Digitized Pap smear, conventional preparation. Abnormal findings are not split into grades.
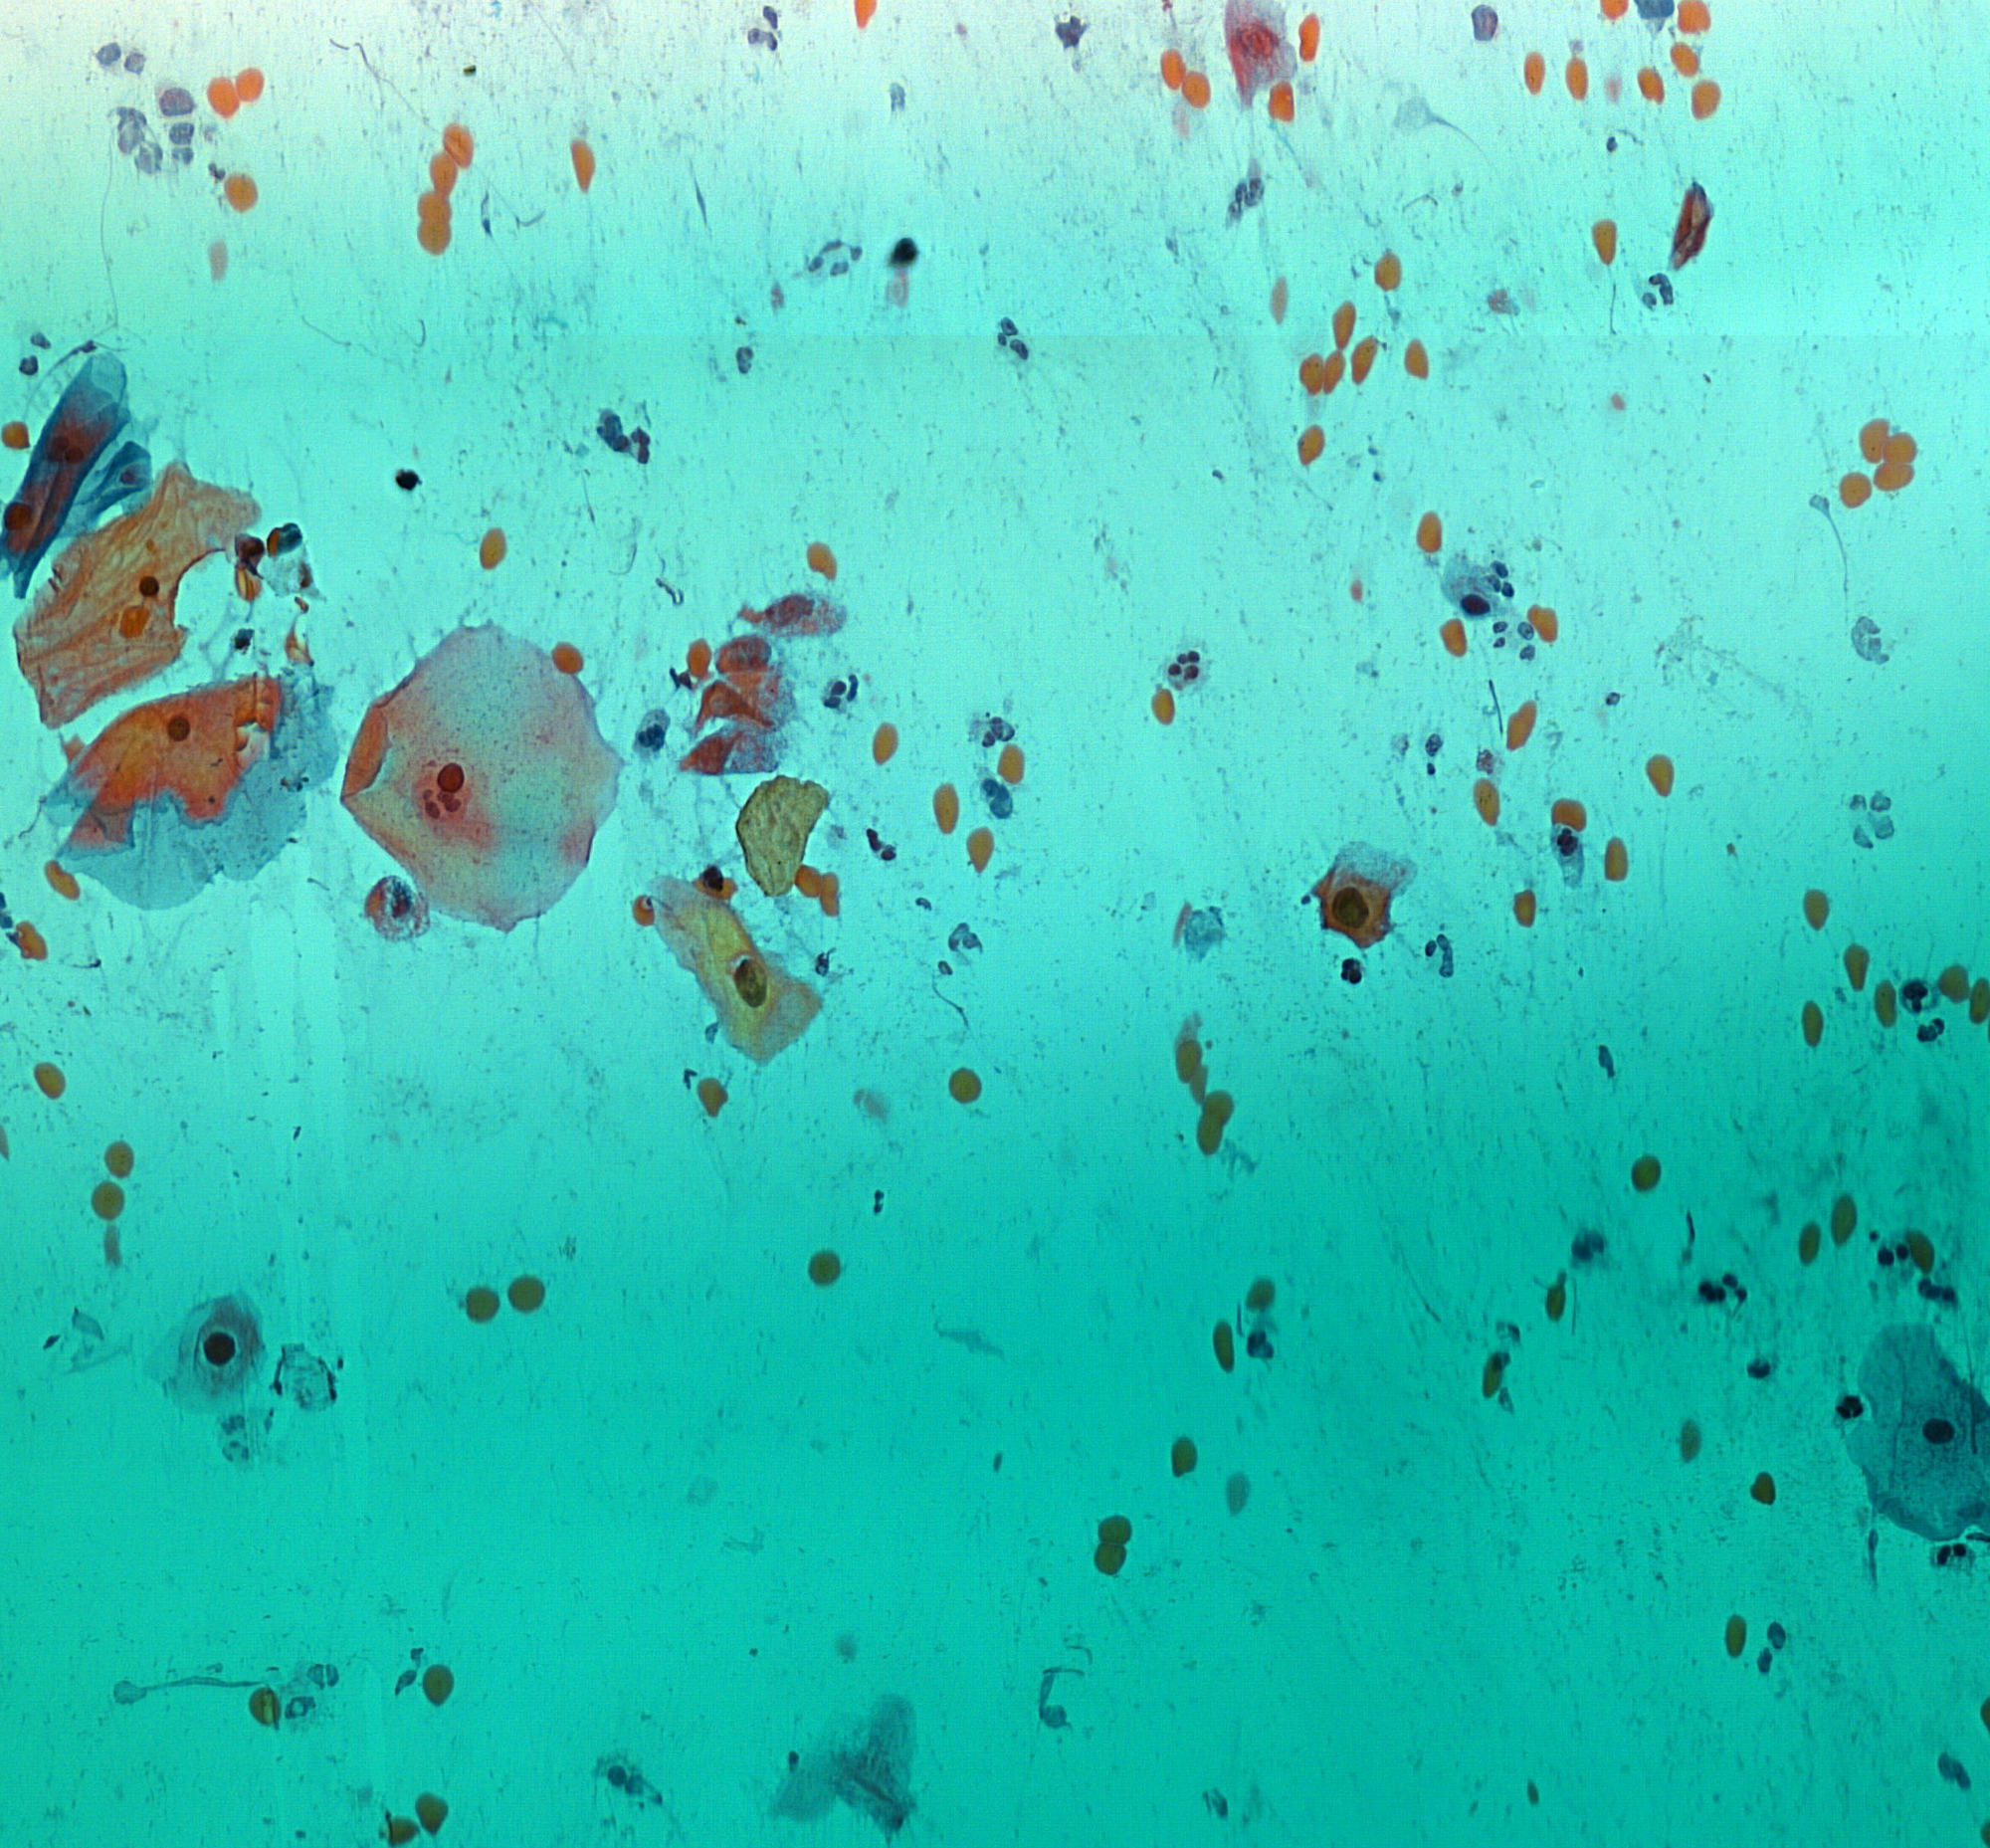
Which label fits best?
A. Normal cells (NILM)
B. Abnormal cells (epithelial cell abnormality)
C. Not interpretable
A. Normal cells (NILM)